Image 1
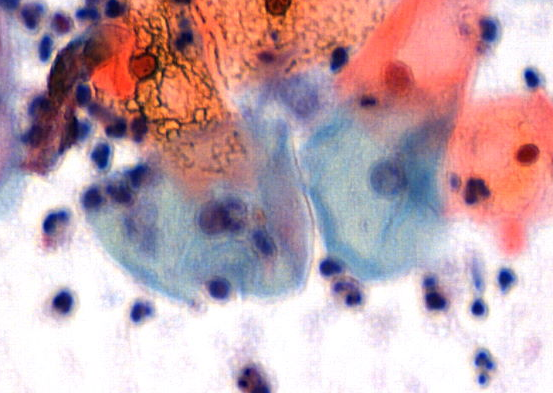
Digitized Pap smear, conventional preparation.
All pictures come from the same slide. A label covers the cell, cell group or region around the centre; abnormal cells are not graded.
Not suitable for evaluation.
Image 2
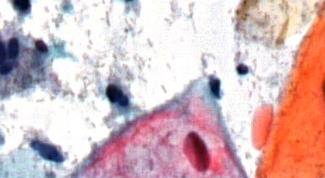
Read as not suitable for evaluation.
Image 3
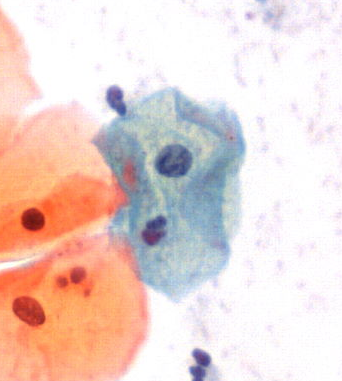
Read as no epithelial abnormality (NILM).
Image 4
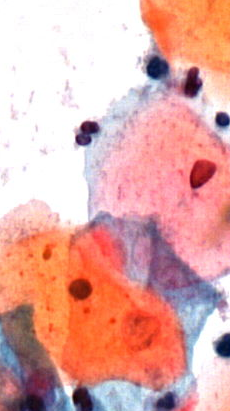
Seen here: no epithelial abnormality (NILM).
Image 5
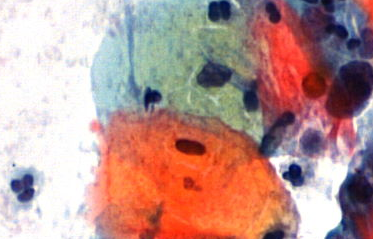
Classified as no epithelial abnormality (NILM).
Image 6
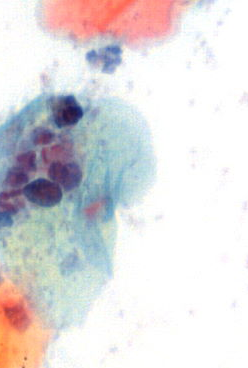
Interpretation: no epithelial abnormality (NILM).